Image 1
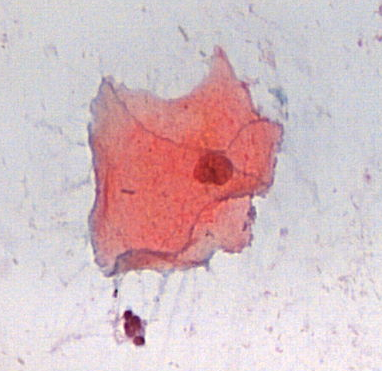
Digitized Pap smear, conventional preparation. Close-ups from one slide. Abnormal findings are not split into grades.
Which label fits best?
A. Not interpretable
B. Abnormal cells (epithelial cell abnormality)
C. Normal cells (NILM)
C. Normal cells (NILM)
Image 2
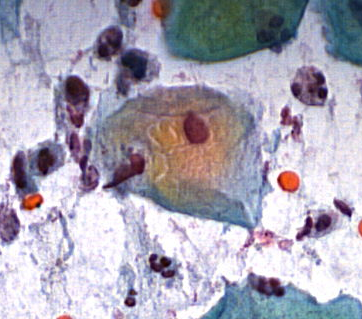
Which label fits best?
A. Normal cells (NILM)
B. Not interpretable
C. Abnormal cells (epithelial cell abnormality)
A. Normal cells (NILM)